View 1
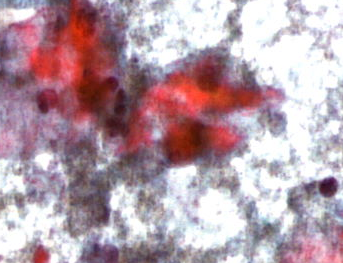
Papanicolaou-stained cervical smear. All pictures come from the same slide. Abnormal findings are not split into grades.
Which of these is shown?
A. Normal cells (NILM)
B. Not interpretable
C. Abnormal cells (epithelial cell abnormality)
B. Not interpretable
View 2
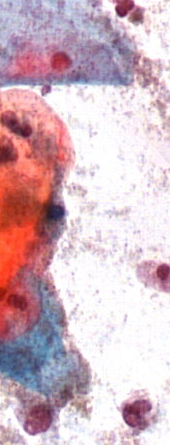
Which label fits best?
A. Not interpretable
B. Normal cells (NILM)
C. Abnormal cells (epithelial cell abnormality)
A. Not interpretable